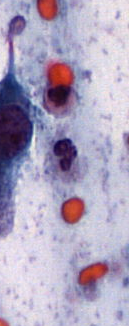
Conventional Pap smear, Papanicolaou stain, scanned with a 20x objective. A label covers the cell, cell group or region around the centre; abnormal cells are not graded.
{"screening_result": "not interpretable"}